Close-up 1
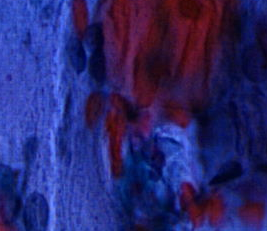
Digitized Pap smear, conventional preparation.
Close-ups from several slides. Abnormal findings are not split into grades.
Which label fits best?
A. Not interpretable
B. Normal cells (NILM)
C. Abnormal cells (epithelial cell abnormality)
A. Not interpretable
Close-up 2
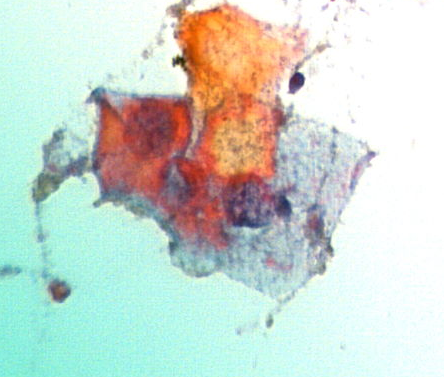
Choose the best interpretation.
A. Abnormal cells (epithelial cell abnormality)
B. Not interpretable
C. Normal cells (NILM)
A. Abnormal cells (epithelial cell abnormality)